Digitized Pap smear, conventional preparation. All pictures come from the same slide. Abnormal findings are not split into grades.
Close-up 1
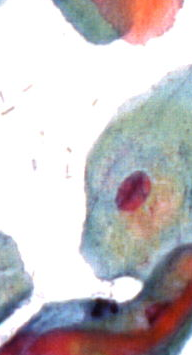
Seen here: not suitable for evaluation.
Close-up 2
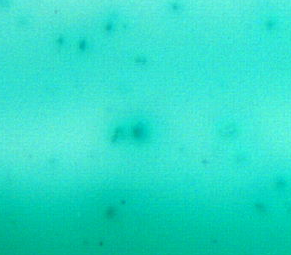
Not suitable for evaluation.